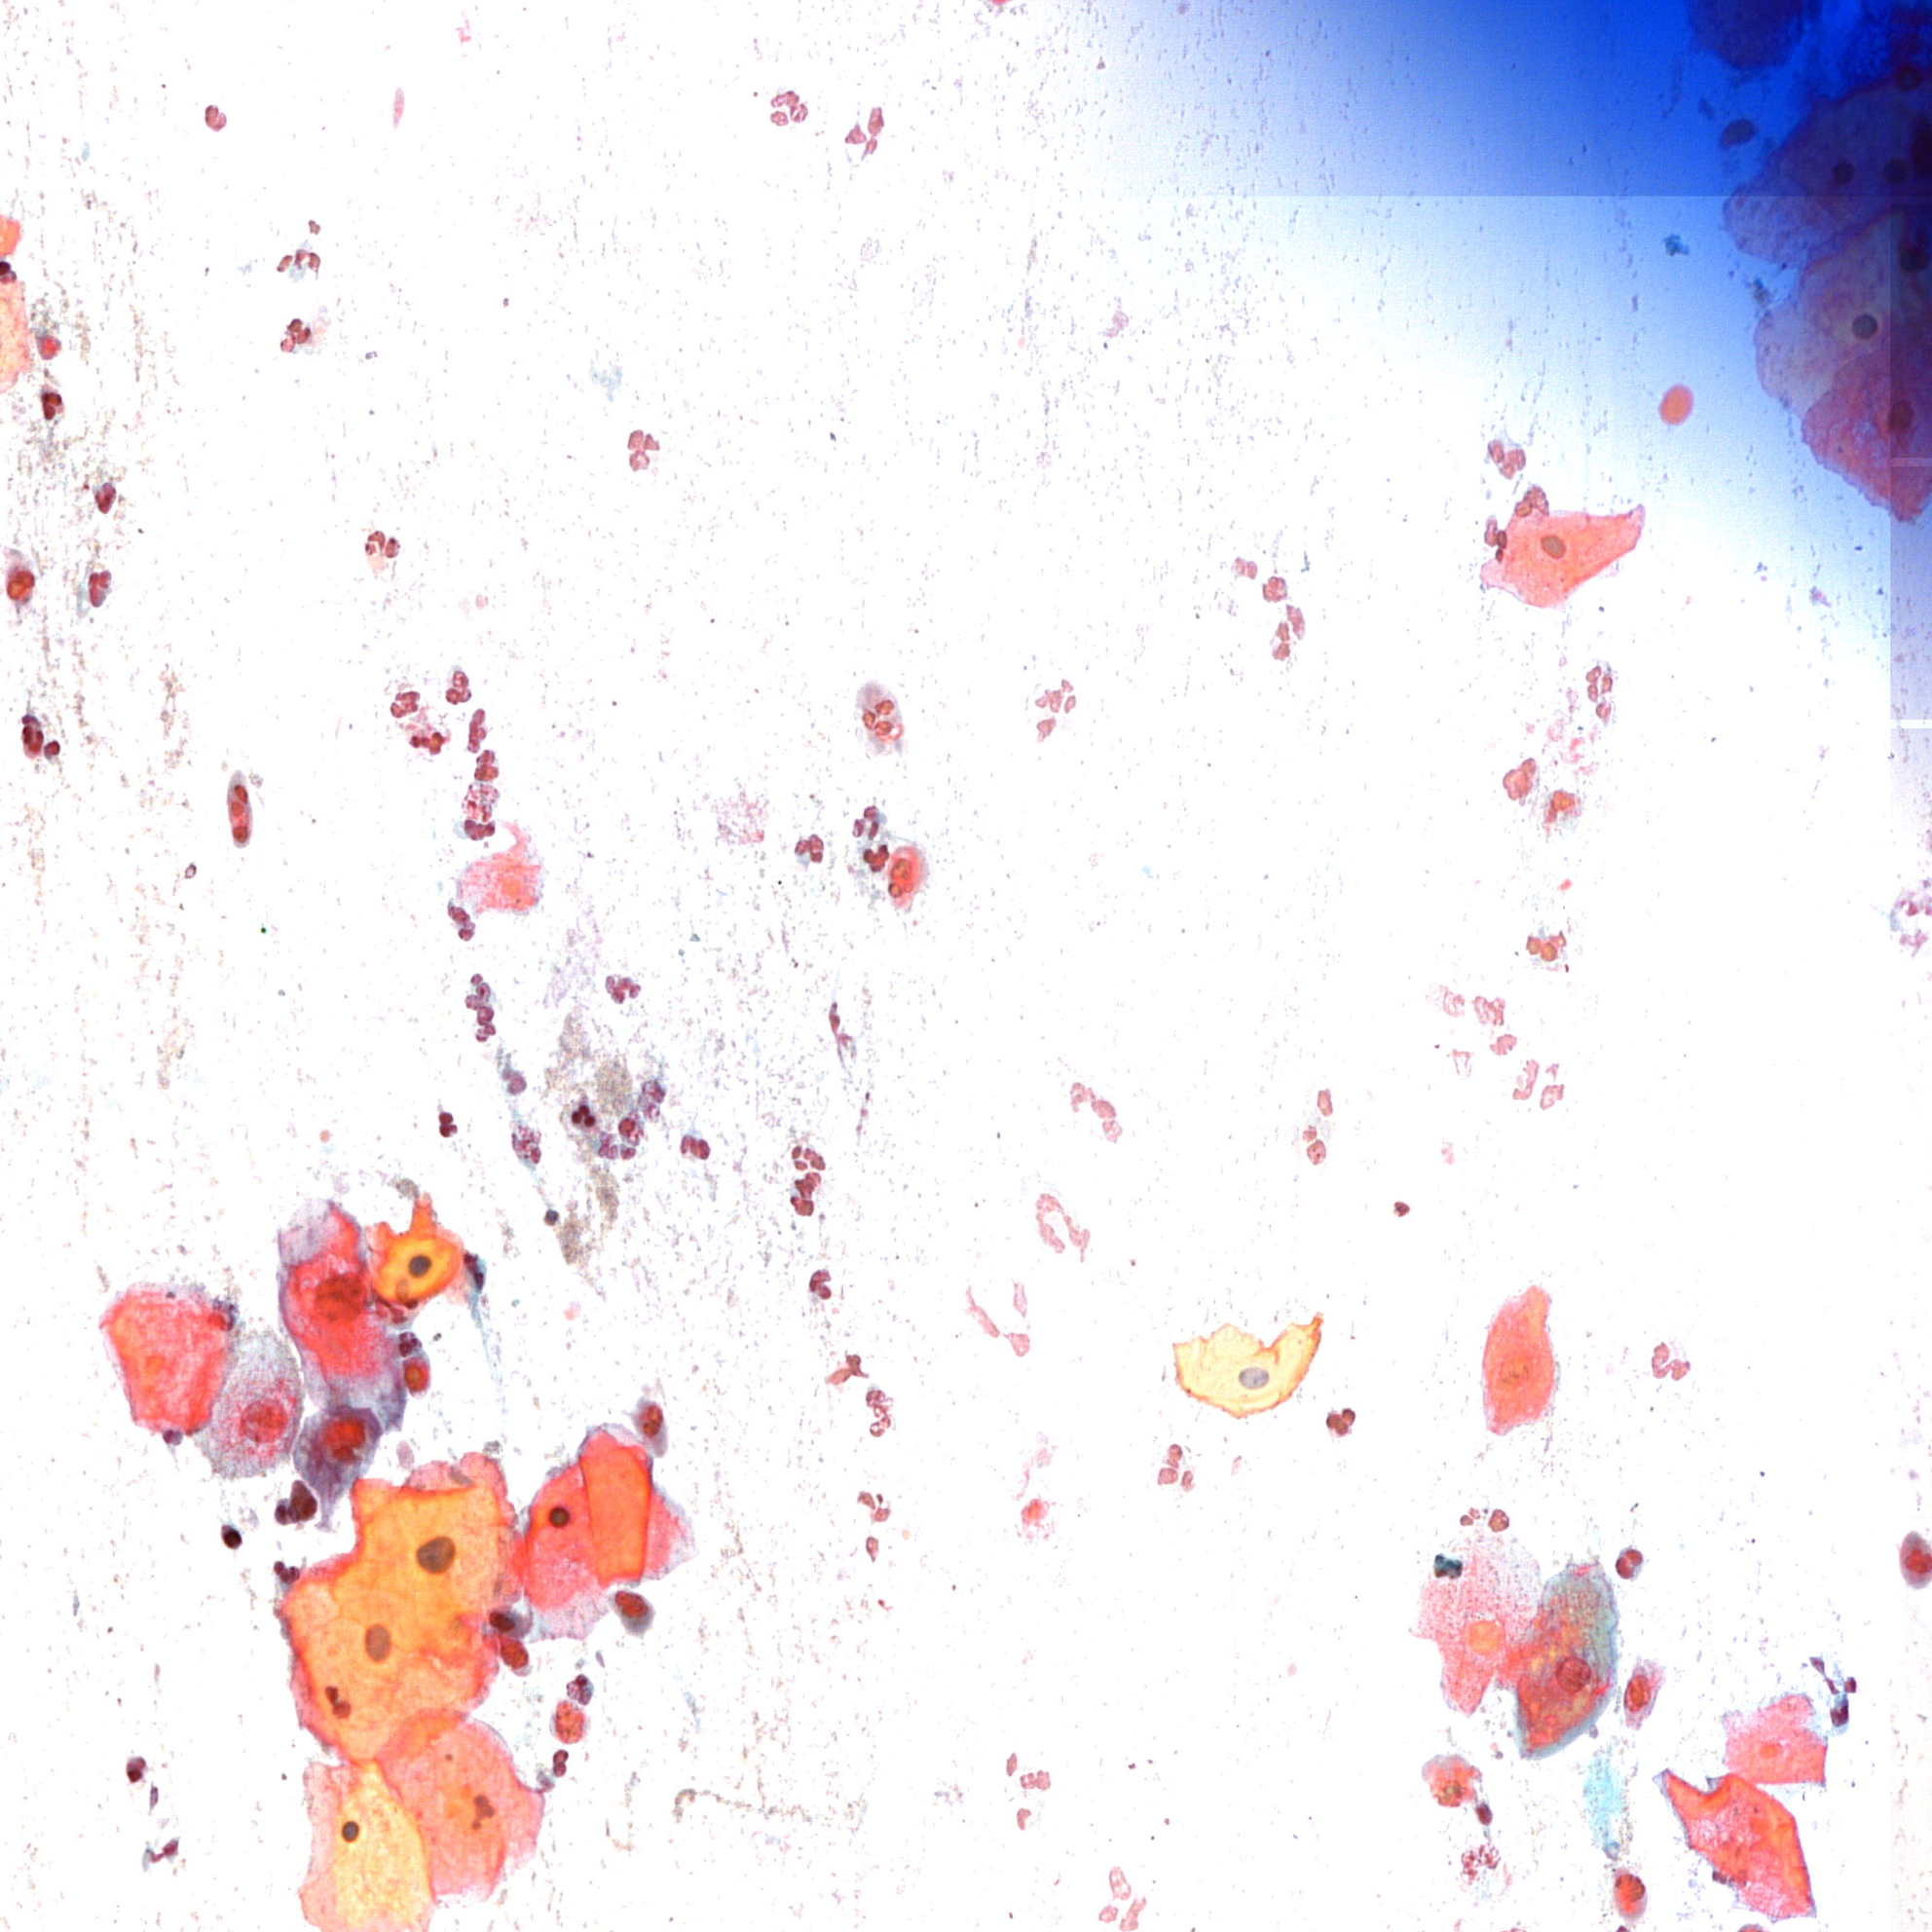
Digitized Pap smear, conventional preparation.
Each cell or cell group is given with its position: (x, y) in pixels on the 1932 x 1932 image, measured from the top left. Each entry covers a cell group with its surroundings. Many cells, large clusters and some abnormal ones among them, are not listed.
Normal, NILM at (1548, 552)
Abnormal cells (epithelial cell abnormality) at (361, 1300)
Normal, NILM at (1234, 1363)
Abnormal cells (epithelial cell abnormality) at (198, 1380)